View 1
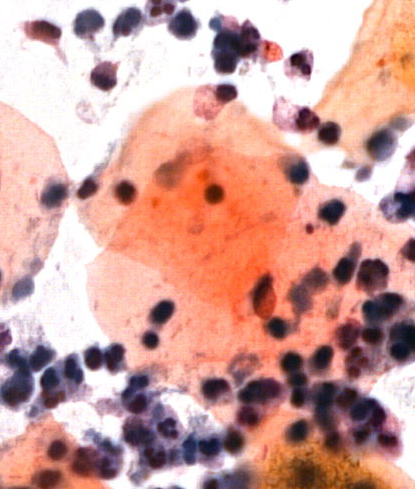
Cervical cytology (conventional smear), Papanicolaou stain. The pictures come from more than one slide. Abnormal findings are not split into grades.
Normal cells (NILM).
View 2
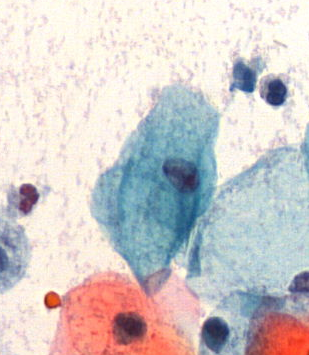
Normal cells (NILM).
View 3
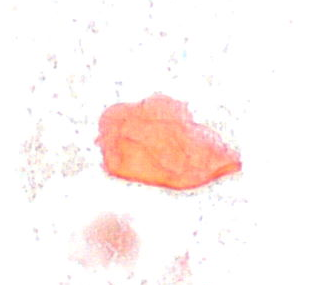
Read as not suitable for evaluation.
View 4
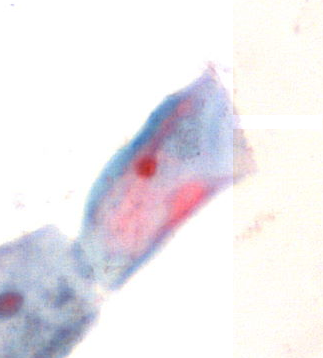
Seen here: normal cells (NILM).
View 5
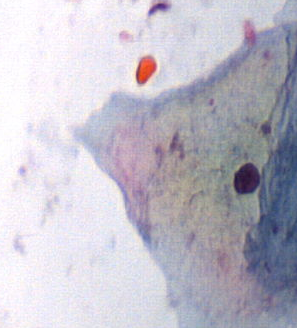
Read as normal cells (NILM).
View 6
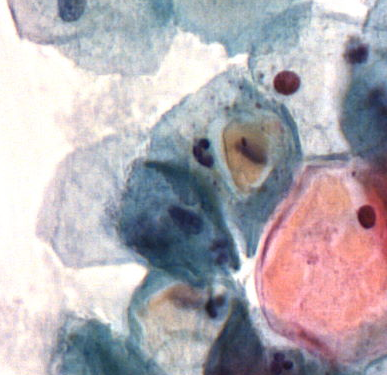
Seen here: normal cells (NILM).
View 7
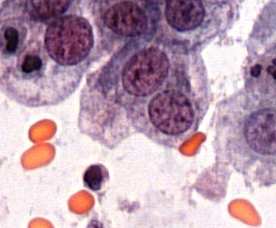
Epithelial cell abnormality.
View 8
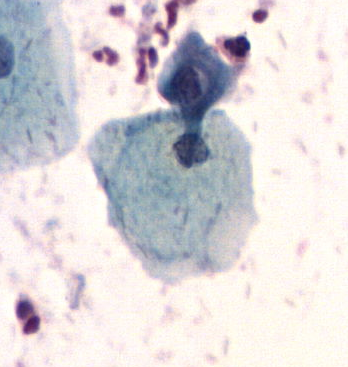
Normal cells (NILM).